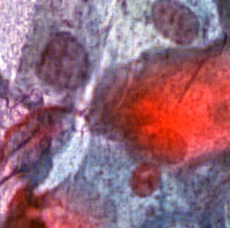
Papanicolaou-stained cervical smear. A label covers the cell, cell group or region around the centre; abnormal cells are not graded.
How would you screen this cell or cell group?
Classified as abnormal epithelial cells.